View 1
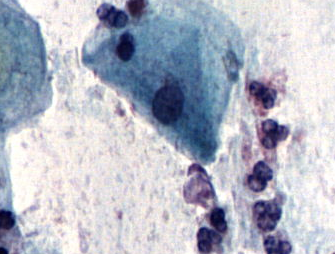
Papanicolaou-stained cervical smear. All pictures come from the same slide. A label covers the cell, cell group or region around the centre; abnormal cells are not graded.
Classified as normal, NILM.
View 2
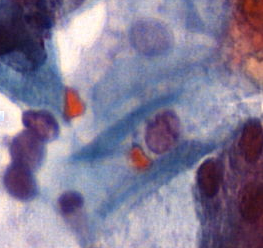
Classified as normal, NILM.
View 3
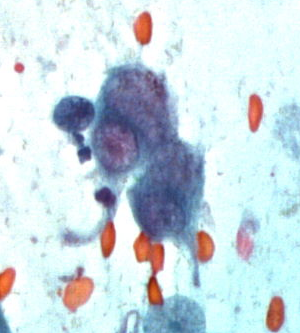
Classified as normal, NILM.
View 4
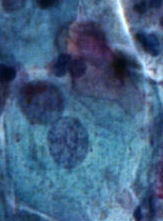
Abnormal epithelial cells.